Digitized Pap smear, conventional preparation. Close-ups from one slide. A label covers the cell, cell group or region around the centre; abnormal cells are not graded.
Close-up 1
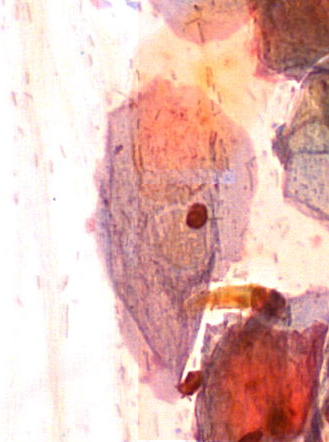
{"screening_result": "normal cells (NILM)"}
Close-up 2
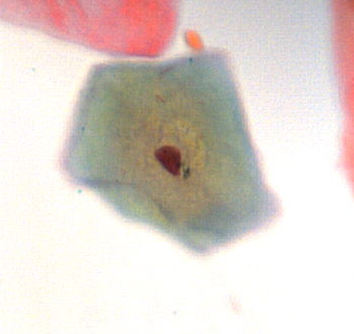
{"screening_result": "normal cells (NILM)"}
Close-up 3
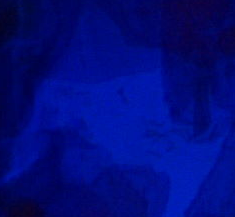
{"screening_result": "not interpretable"}
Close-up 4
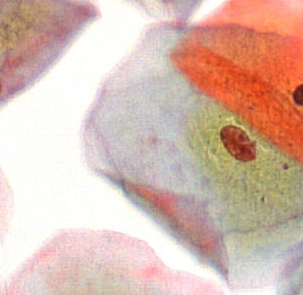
{"screening_result": "normal cells (NILM)"}
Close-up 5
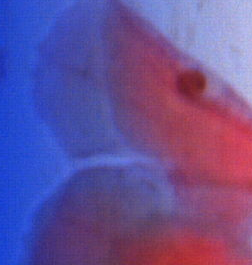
{"screening_result": "not interpretable"}